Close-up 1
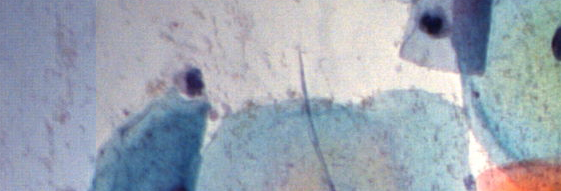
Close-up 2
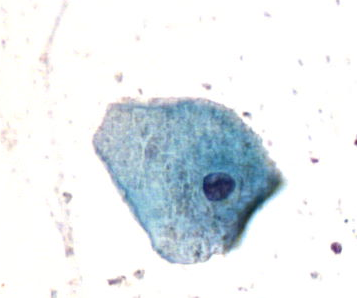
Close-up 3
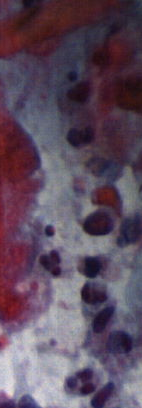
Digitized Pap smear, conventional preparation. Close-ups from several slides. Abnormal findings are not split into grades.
{"close-up_1": "not interpretable", "close-up_2": "normal cells (NILM)", "close-up_3": "not interpretable"}